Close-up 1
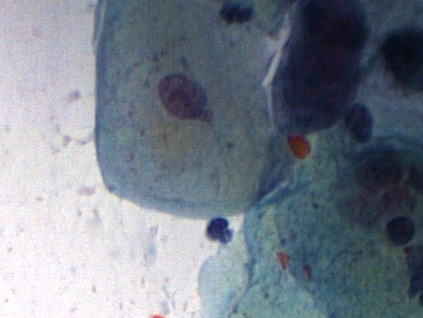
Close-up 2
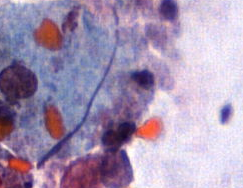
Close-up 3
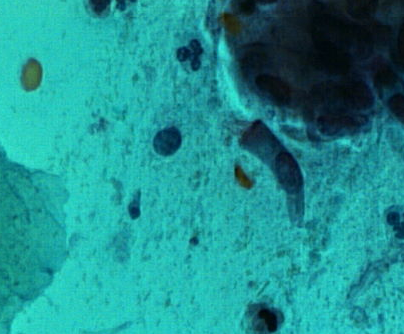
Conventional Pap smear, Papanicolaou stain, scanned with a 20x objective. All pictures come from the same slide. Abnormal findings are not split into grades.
Close-up 1: no epithelial abnormality (NILM)
Close-up 2: no epithelial abnormality (NILM)
Close-up 3: no epithelial abnormality (NILM)